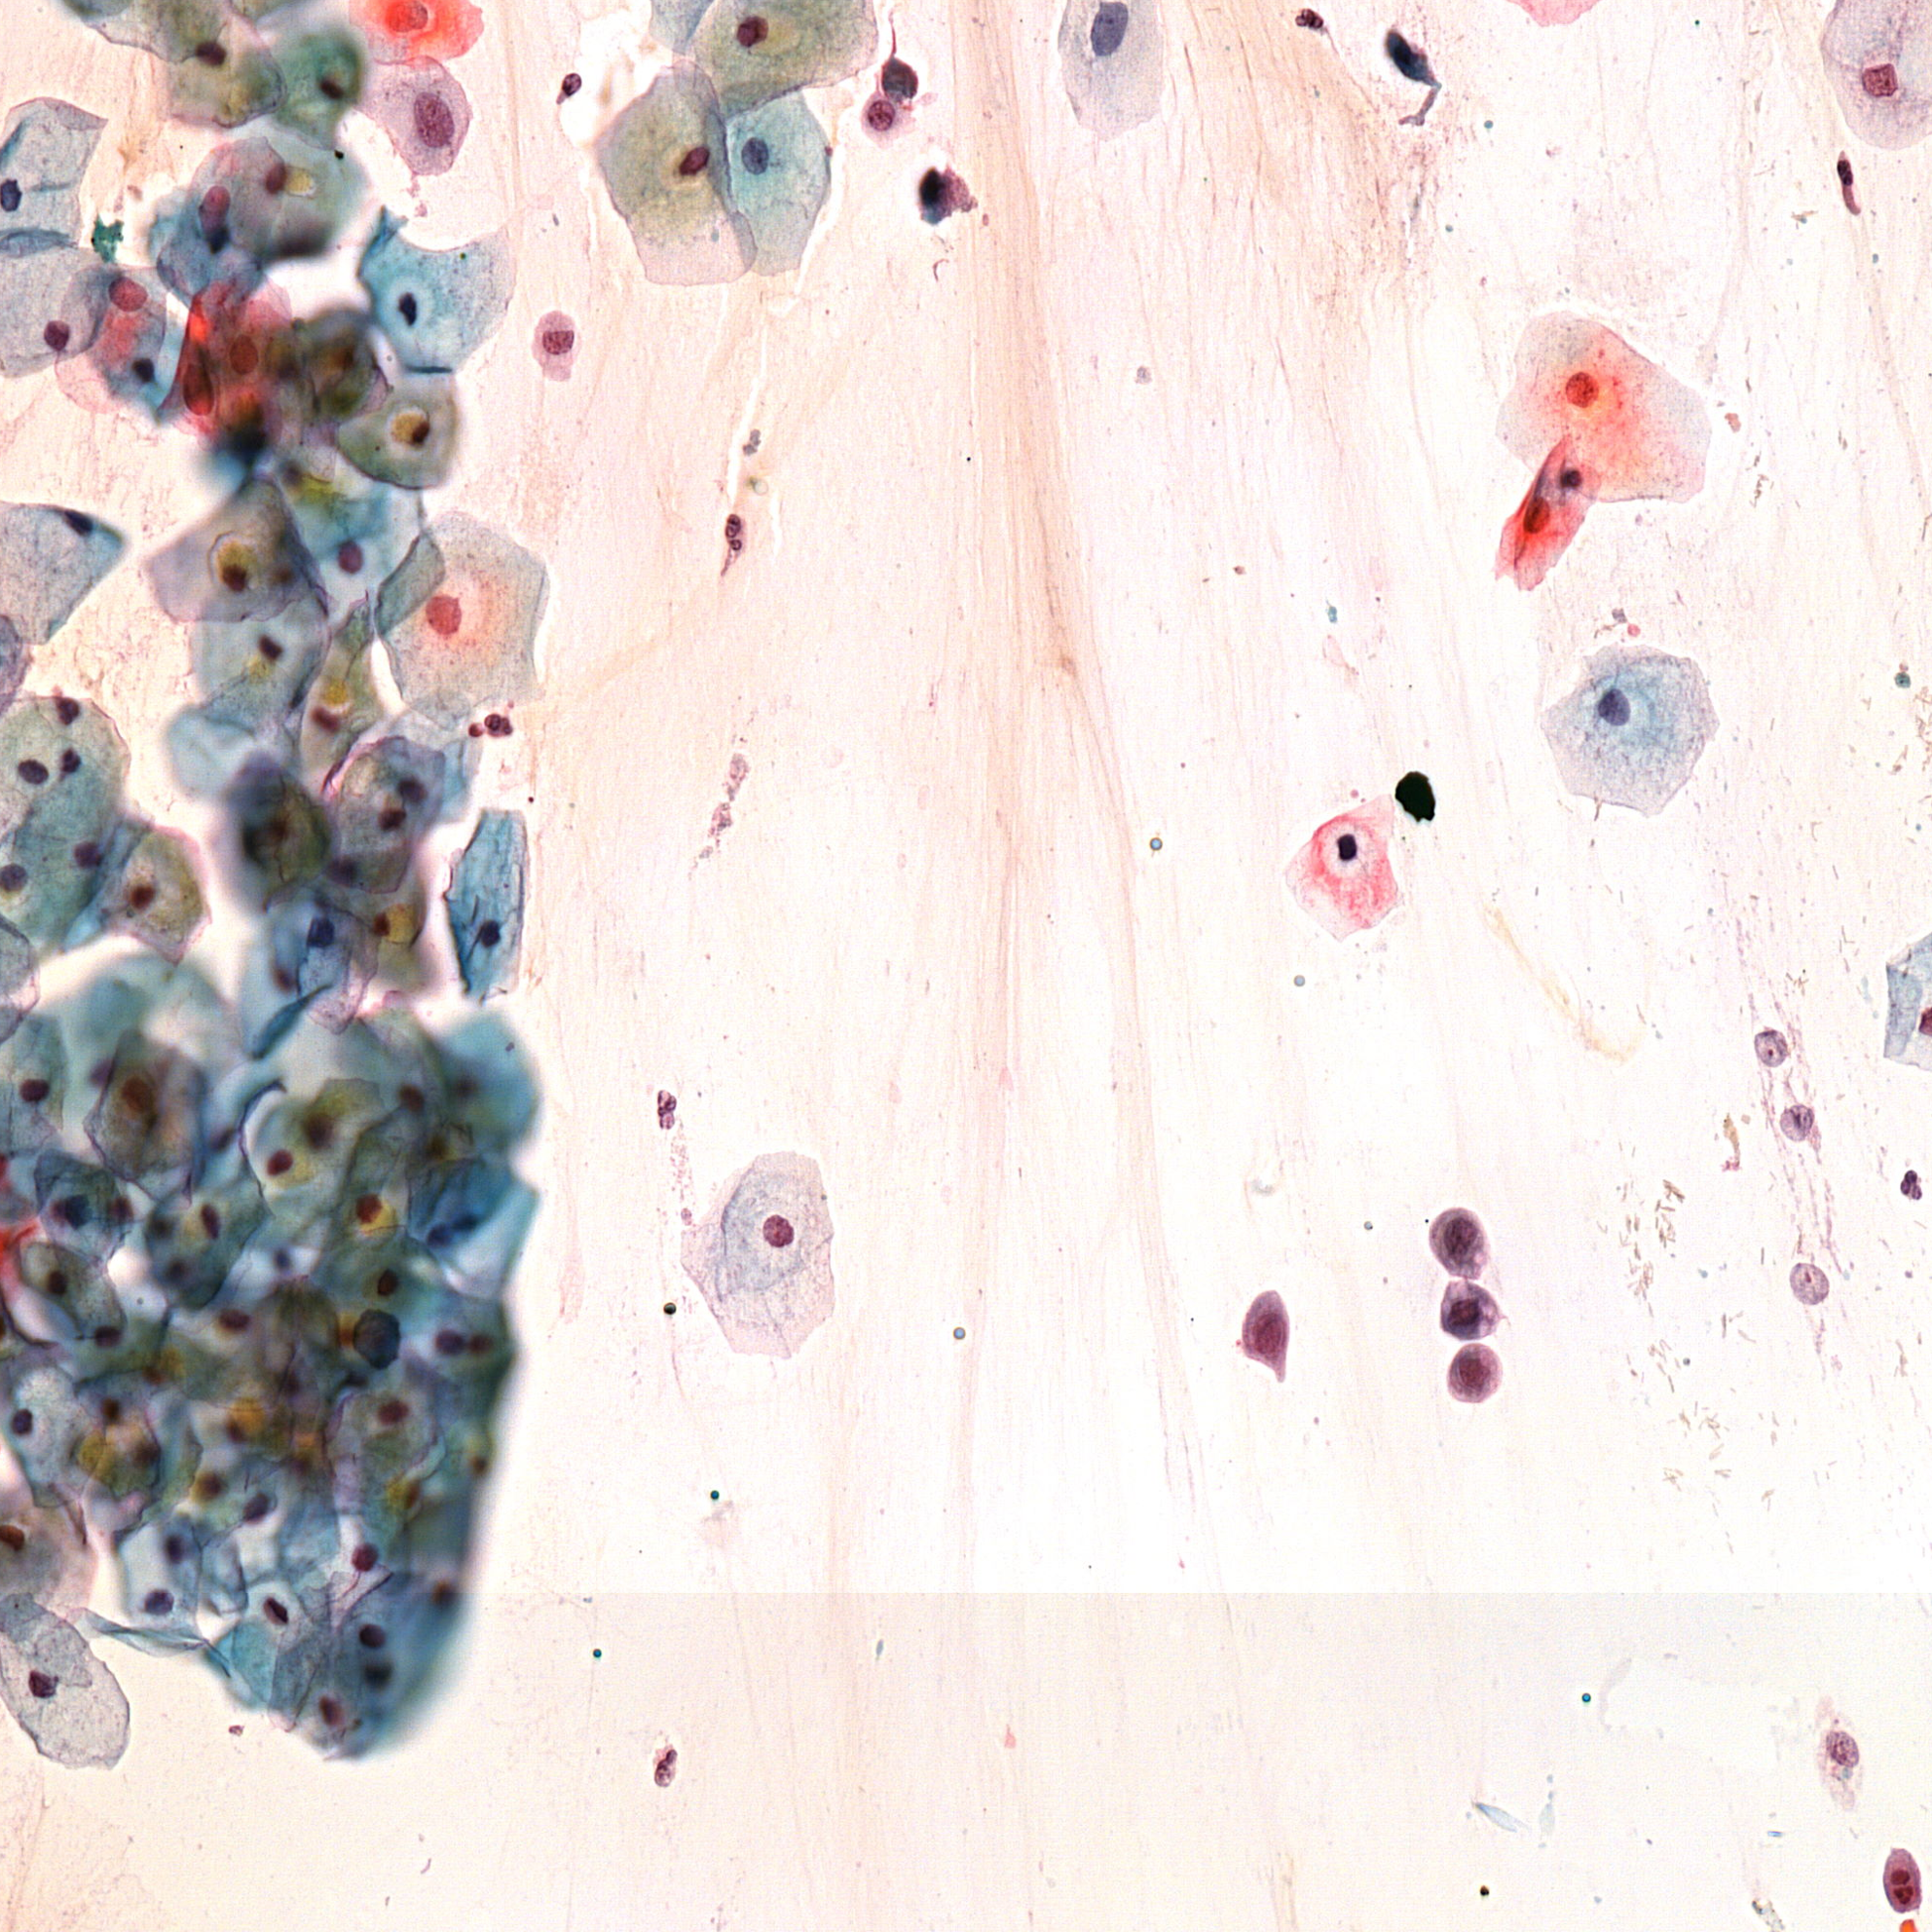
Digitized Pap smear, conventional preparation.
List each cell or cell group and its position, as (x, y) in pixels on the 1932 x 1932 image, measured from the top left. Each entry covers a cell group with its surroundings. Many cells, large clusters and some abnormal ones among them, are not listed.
Abnormal cells (epithelial cell abnormality): (416, 24)
Normal cells (NILM): (1578, 417); (310, 943); (761, 1252)
Not interpretable: (218, 1566)